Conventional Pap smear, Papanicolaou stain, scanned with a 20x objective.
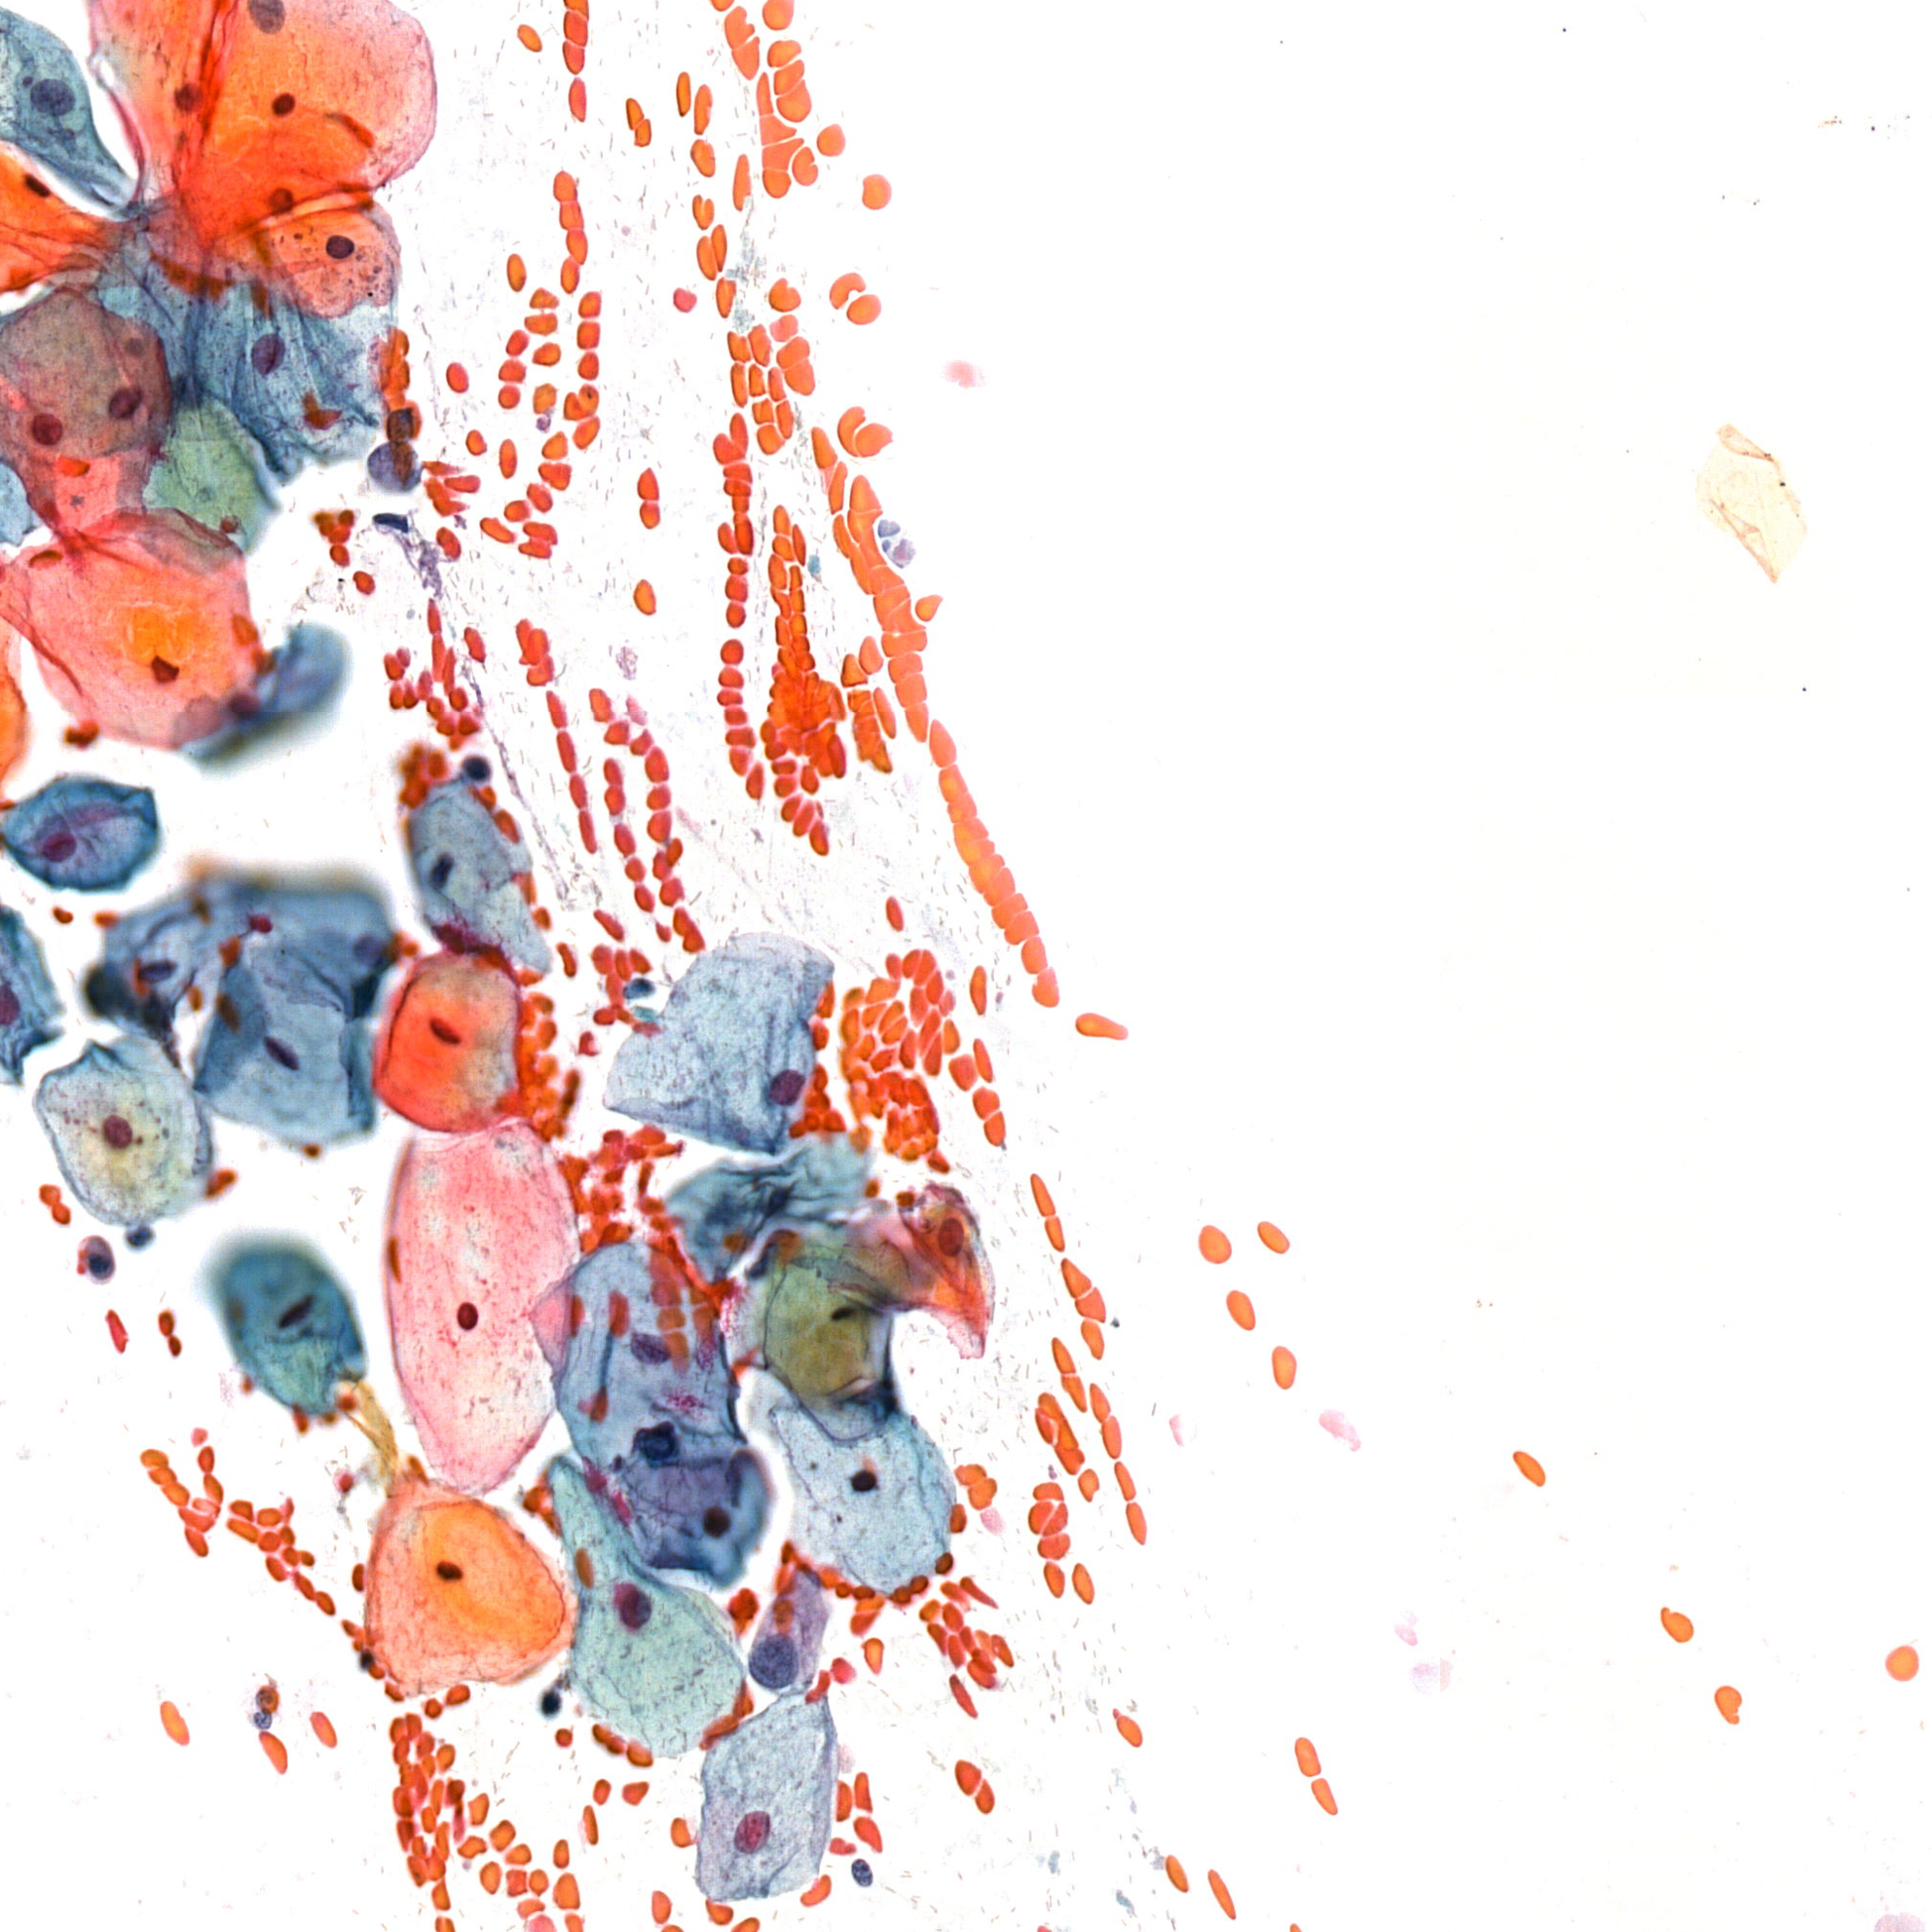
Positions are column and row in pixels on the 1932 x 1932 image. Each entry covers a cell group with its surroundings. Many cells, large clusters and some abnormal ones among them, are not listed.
Abnormal epithelial cells: column 767, row 1783
Negative for intraepithelial lesion or malignancy (NILM): column 228, row 695; column 93, row 834; column 471, row 865; column 242, row 1049